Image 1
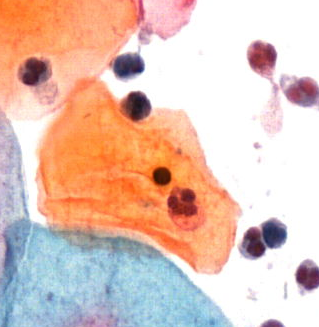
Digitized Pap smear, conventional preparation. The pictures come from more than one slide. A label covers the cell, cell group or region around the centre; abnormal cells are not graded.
Interpretation: normal, NILM.
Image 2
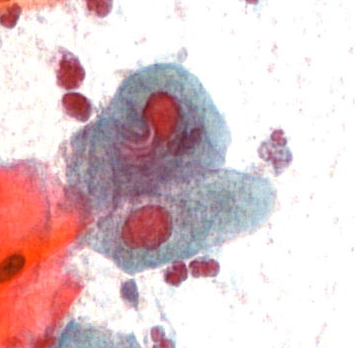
Classified as epithelial cell abnormality.
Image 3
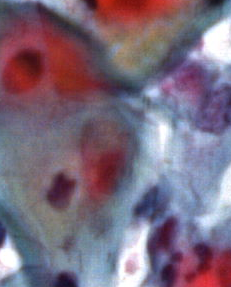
Seen here: not interpretable.
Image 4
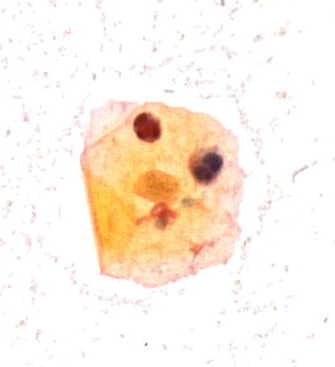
Interpretation: normal, NILM.
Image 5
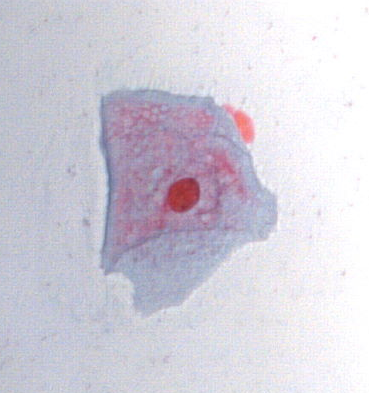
Normal, NILM.
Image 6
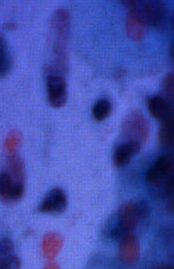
Classified as not interpretable.
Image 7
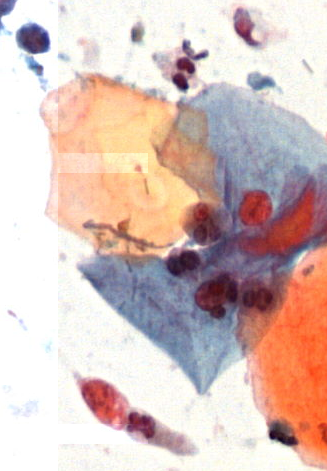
Normal, NILM.
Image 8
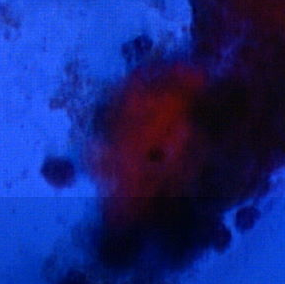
Interpretation: not interpretable.